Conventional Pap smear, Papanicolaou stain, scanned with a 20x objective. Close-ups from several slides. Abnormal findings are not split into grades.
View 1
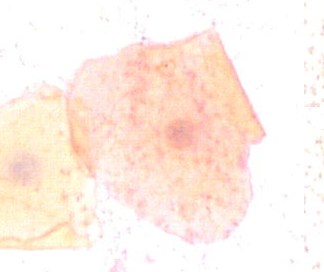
{"screening_result": "normal cells (NILM)"}
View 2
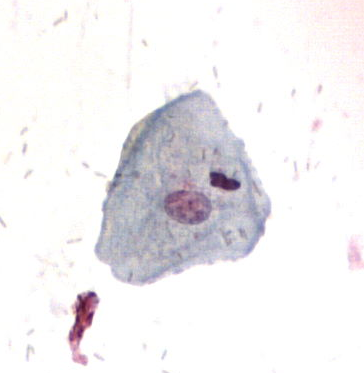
{"screening_result": "normal cells (NILM)"}
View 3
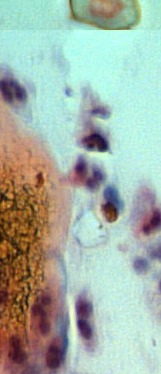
{"screening_result": "not interpretable"}